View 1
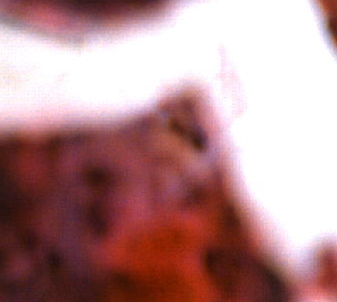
Papanicolaou-stained cervical smear.
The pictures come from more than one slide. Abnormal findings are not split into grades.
{"screening_result": "not interpretable"}
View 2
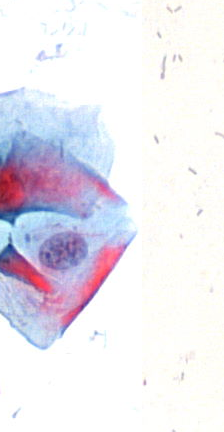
{"screening_result": "normal cells (NILM)"}
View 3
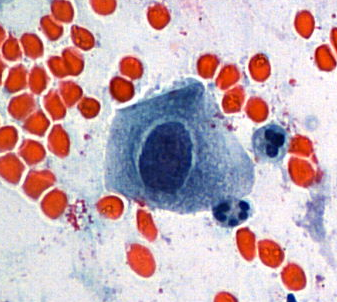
{"screening_result": "abnormal cells (epithelial cell abnormality)"}
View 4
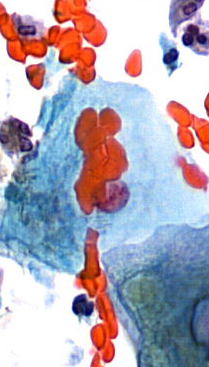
{"screening_result": "normal cells (NILM)"}
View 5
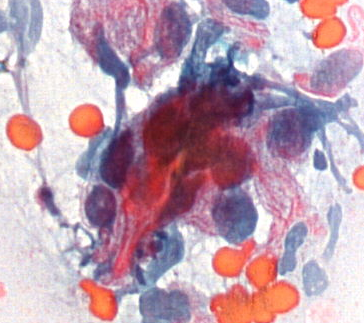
{"screening_result": "abnormal cells (epithelial cell abnormality)"}